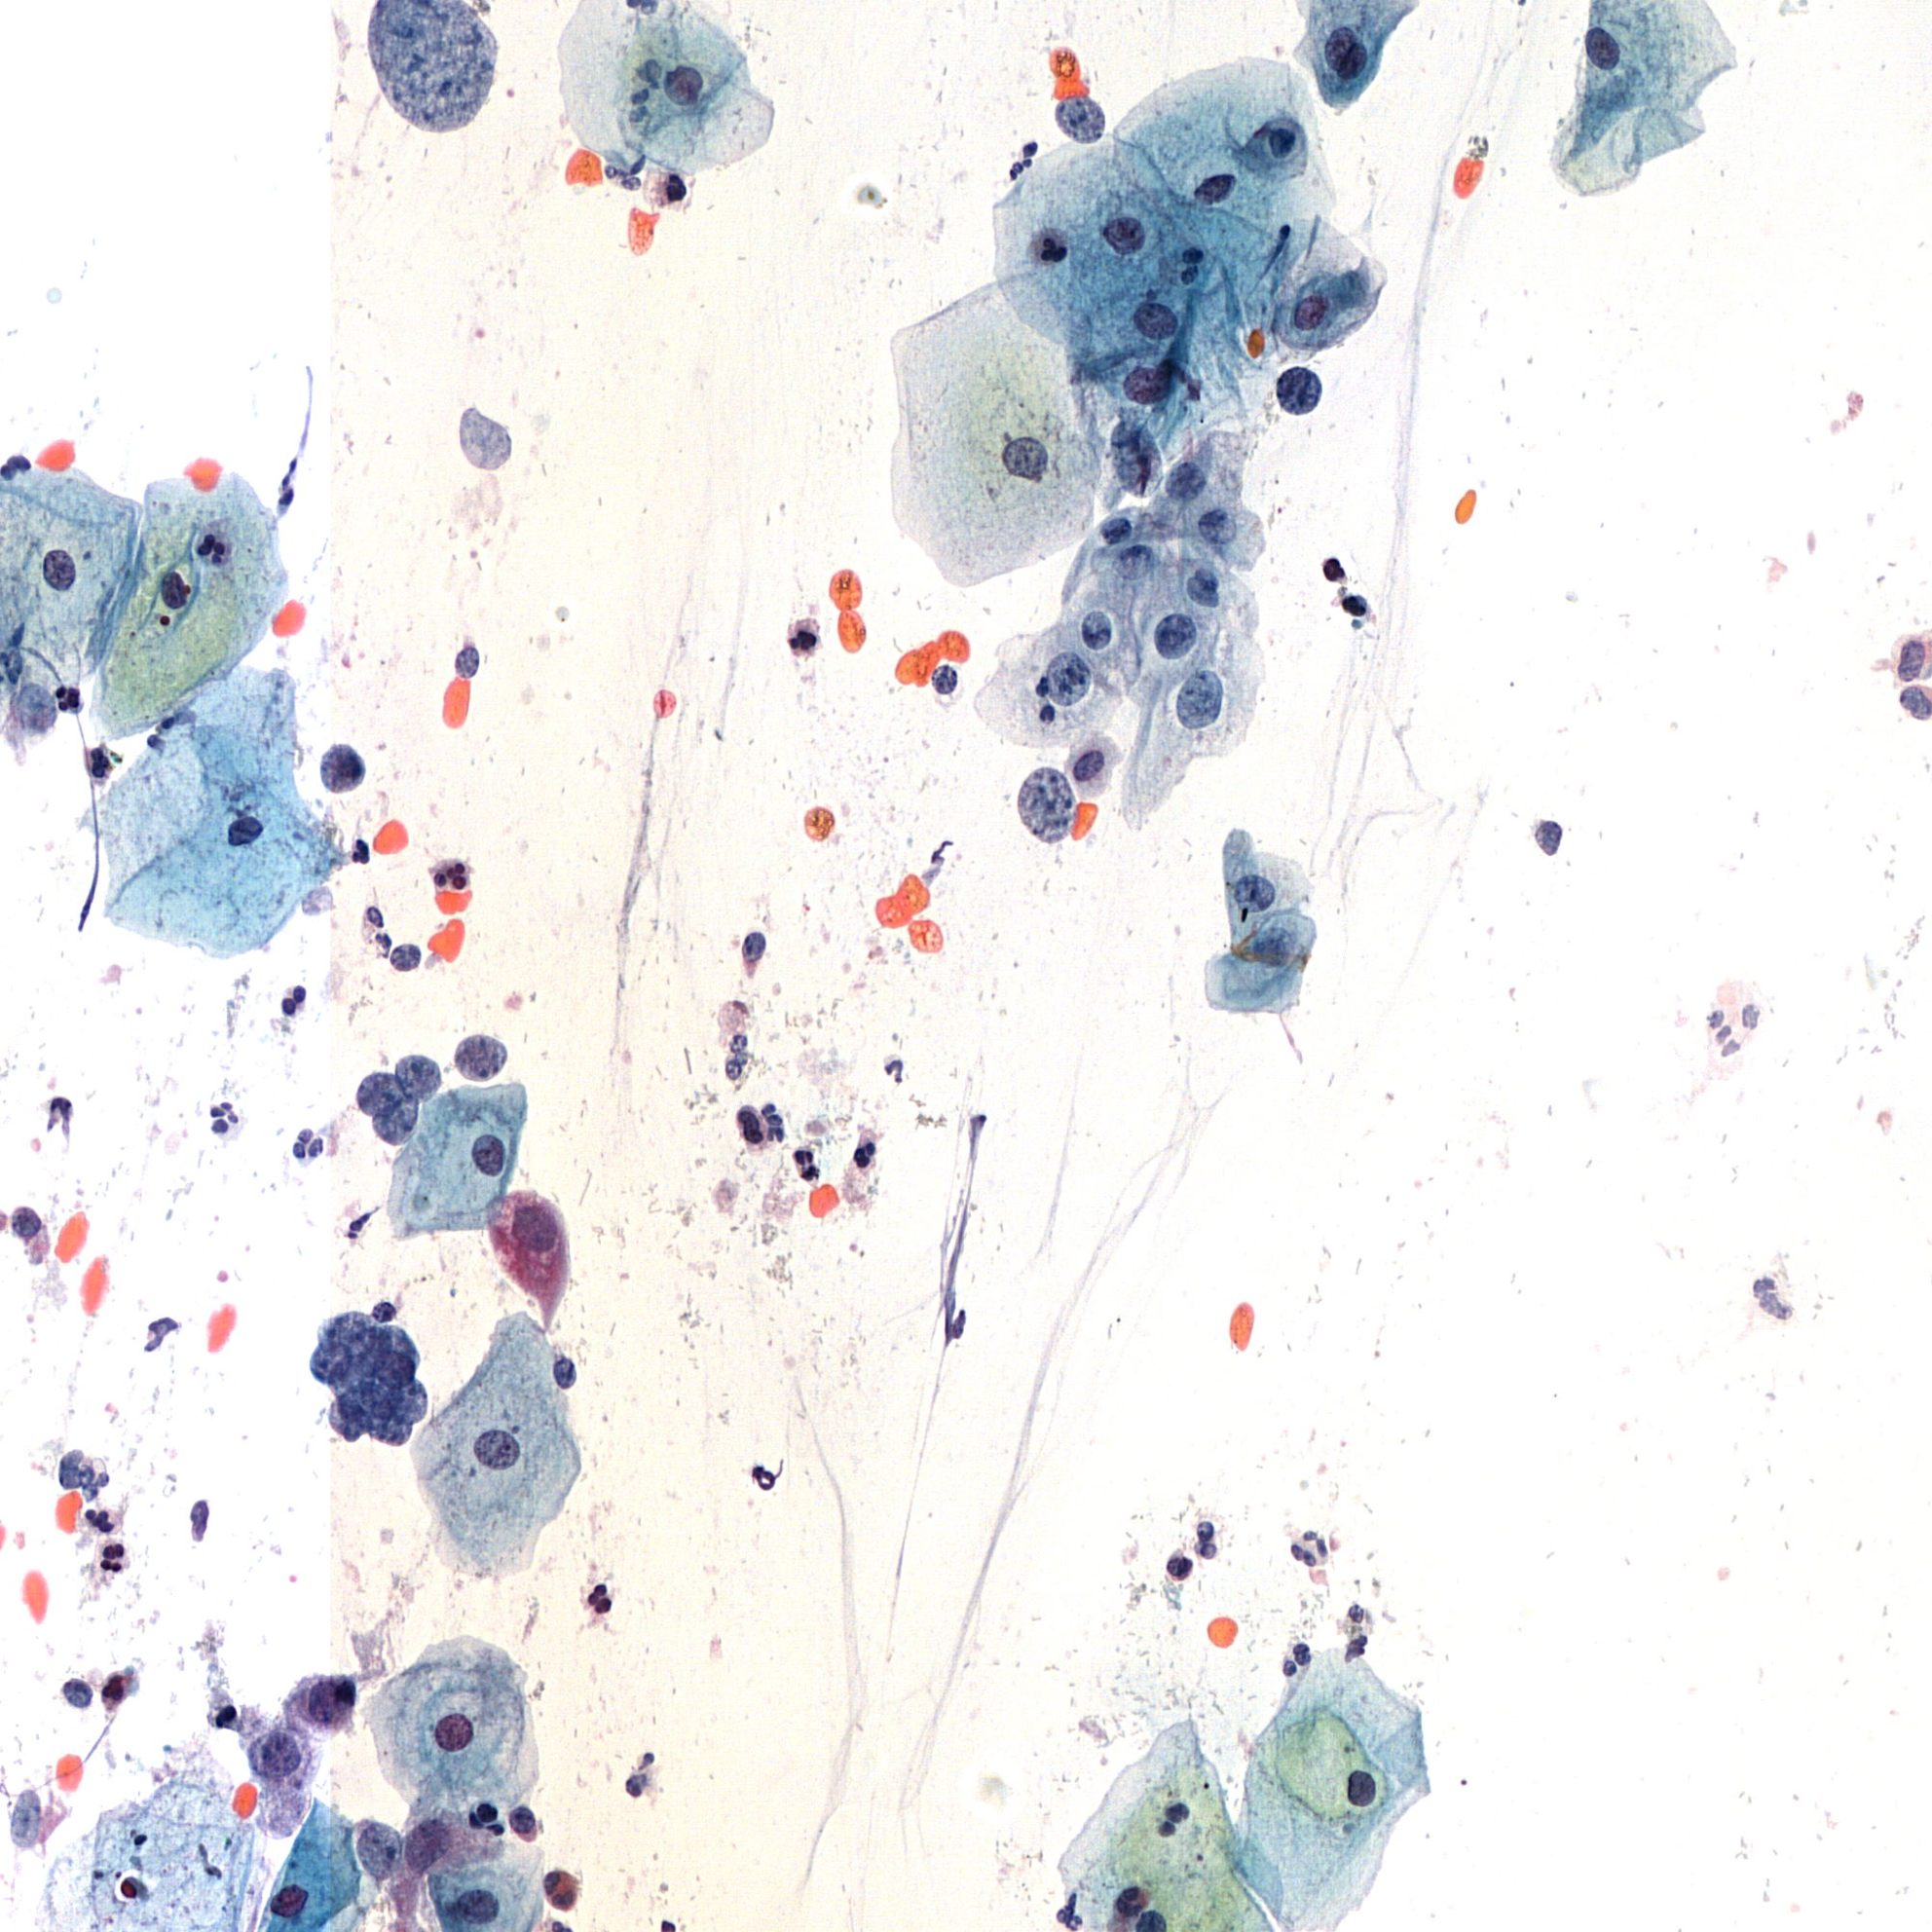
Digitized Pap smear, conventional preparation.
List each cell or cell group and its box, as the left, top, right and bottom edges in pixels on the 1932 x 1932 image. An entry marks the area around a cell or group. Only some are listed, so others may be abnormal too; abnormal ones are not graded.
1. No epithelial abnormality (NILM): left=342, top=1304, right=657, bottom=1637